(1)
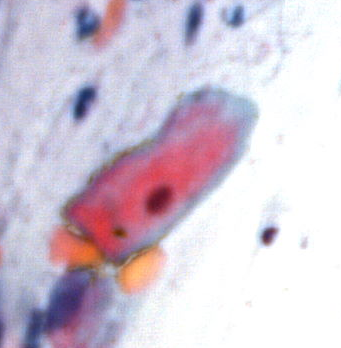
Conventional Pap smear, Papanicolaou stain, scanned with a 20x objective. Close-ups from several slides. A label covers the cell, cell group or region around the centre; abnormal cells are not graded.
{"screening_result": "not interpretable"}
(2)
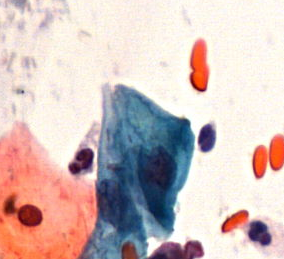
{"screening_result": "normal cells (NILM)"}
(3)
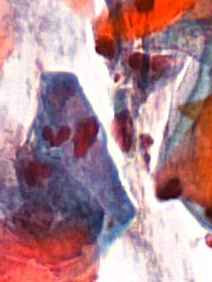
{"screening_result": "normal cells (NILM)"}
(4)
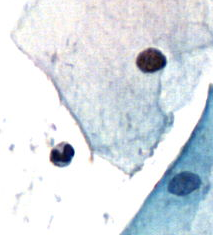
{"screening_result": "normal cells (NILM)"}
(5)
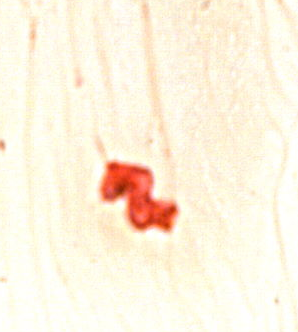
{"screening_result": "not interpretable"}
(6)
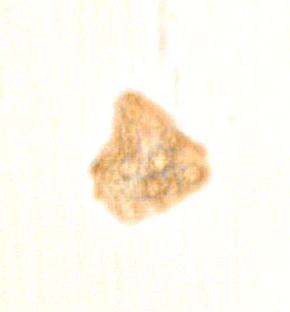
{"screening_result": "not interpretable"}